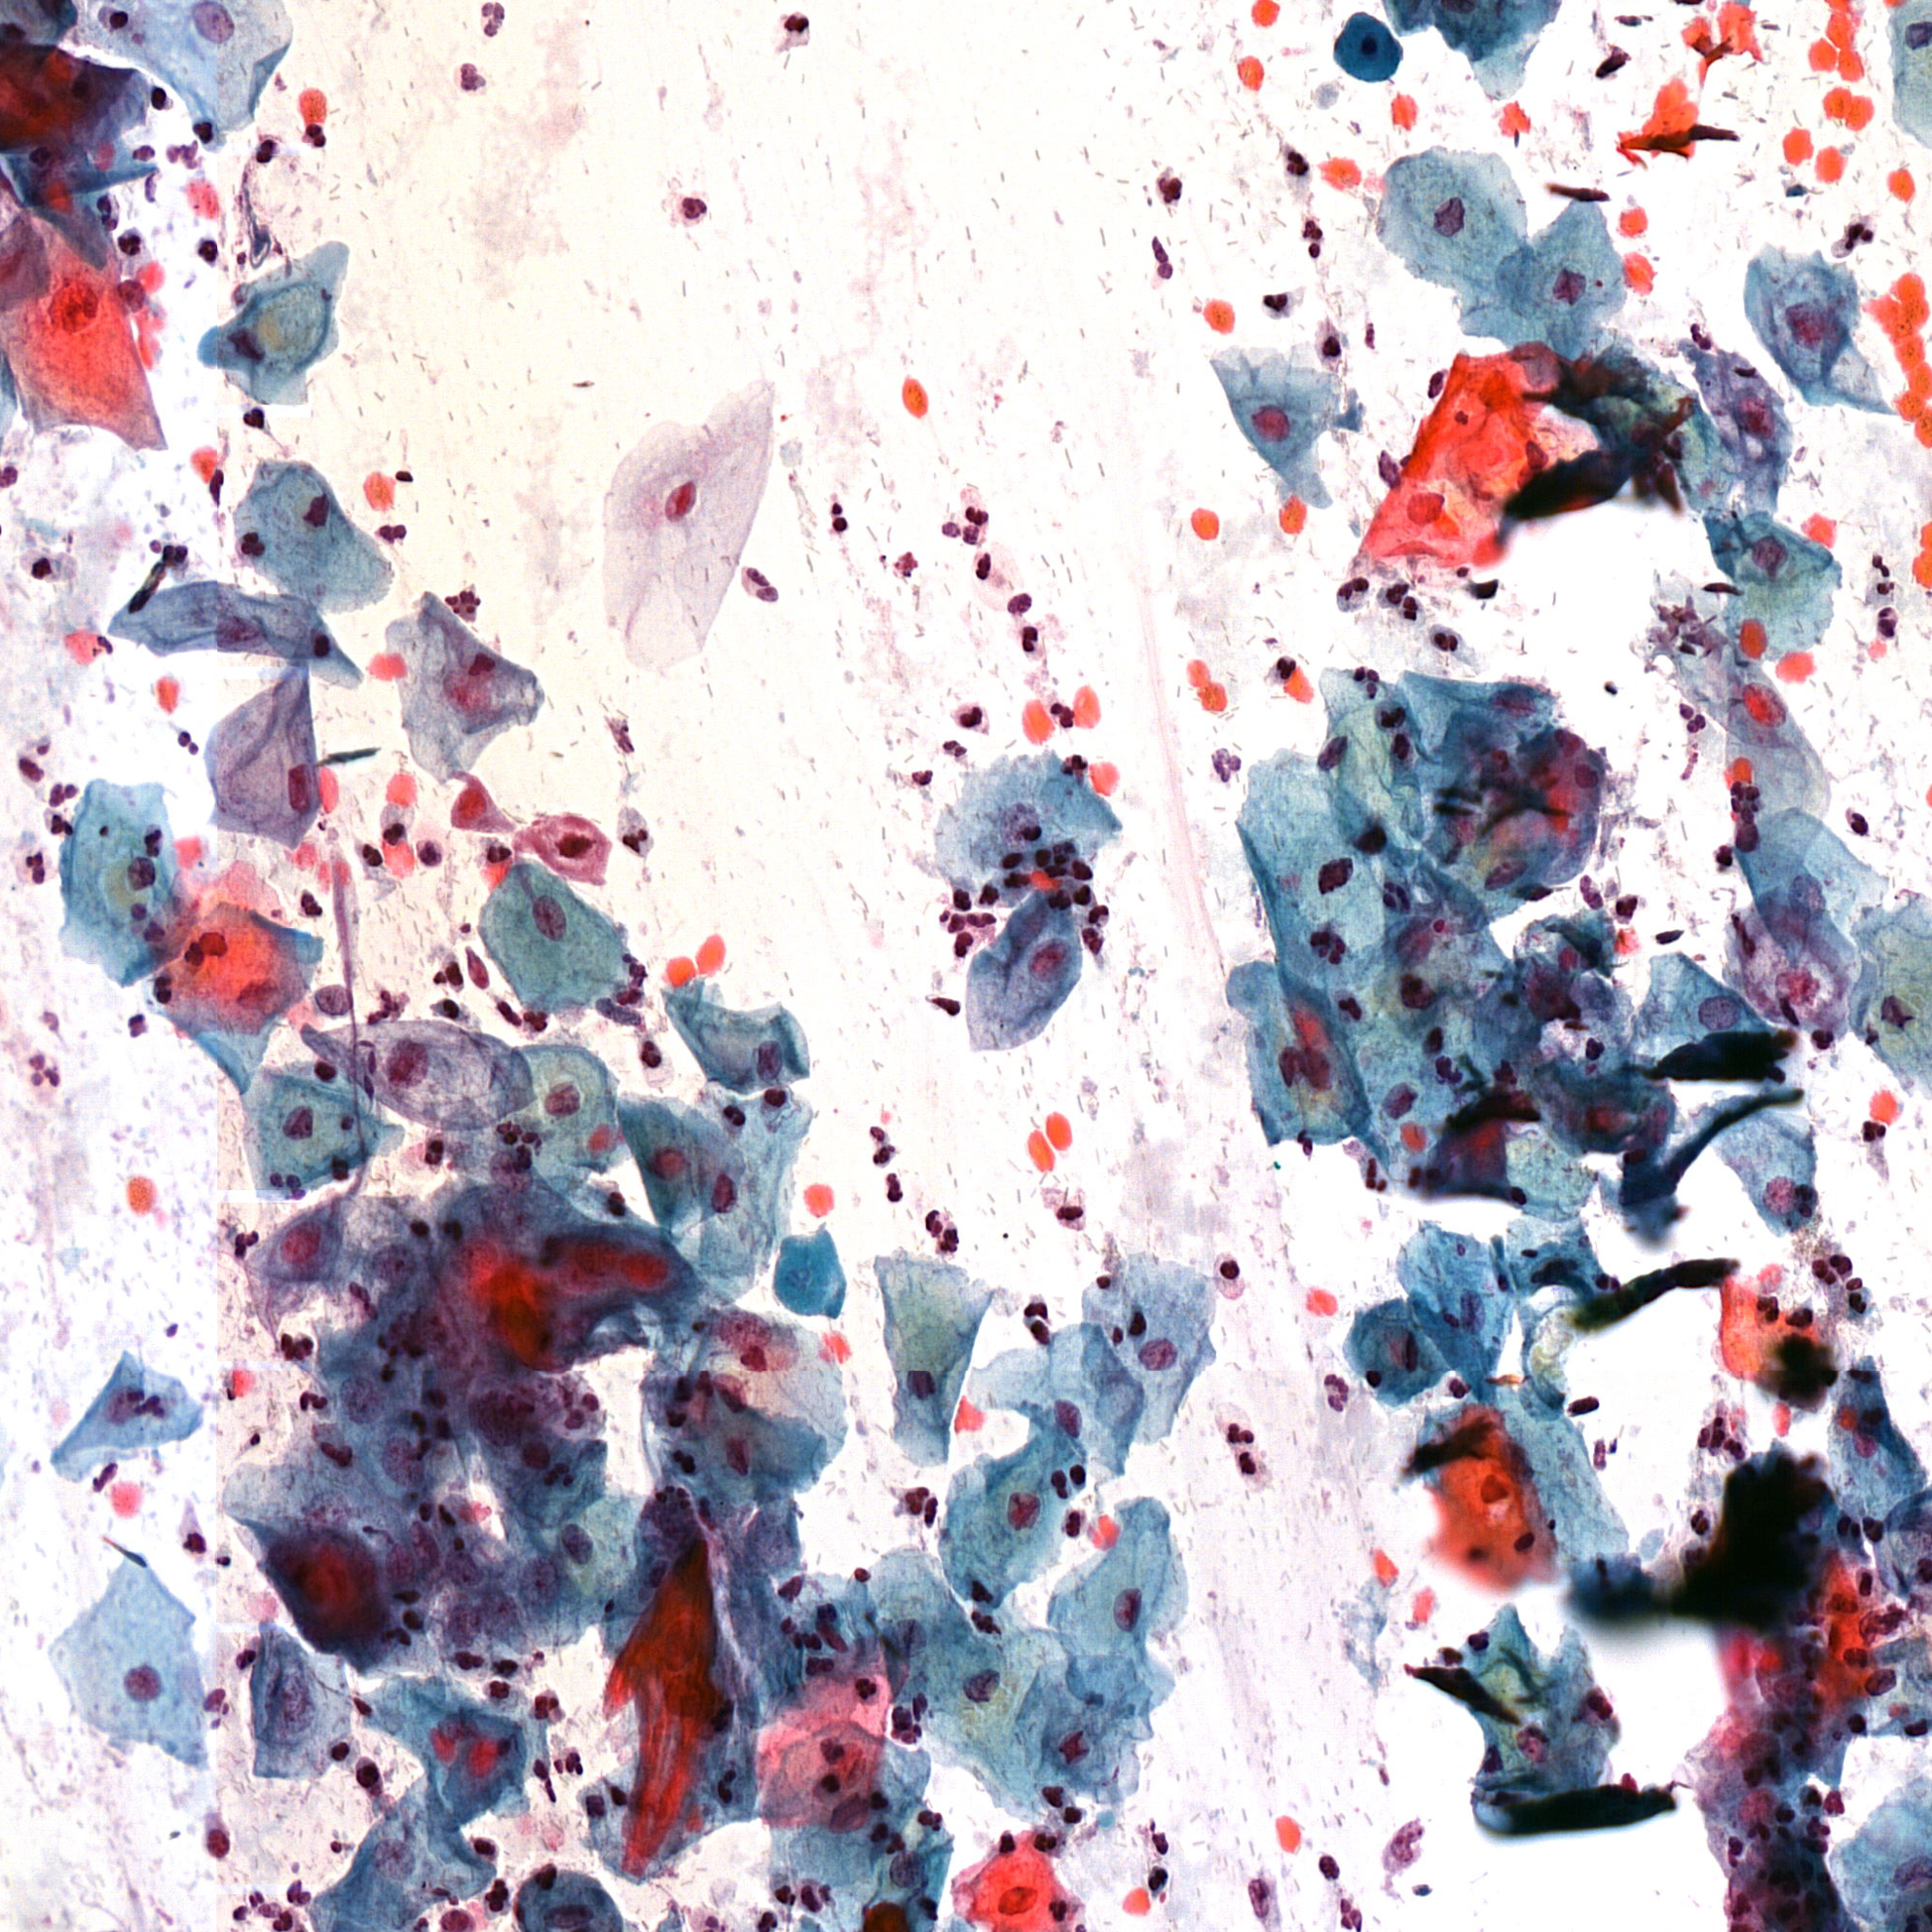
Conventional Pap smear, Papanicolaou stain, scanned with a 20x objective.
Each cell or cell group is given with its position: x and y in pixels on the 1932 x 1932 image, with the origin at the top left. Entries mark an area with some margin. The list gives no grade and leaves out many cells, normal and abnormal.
1. Normal cells (NILM): x=197, y=62
2. Normal cells (NILM): x=276, y=325
3. Abnormal cells (epithelial cell abnormality): x=1818, y=330
4. Normal cells (NILM): x=1282, y=429
5. Abnormal cells (epithelial cell abnormality): x=469, y=680
6. Abnormal cells (epithelial cell abnormality): x=1812, y=854
7. Normal cells (NILM): x=1024, y=901
8. Normal cells (NILM): x=202, y=924
9. Normal cells (NILM): x=558, y=941
10. Normal cells (NILM): x=315, y=1118
11. Normal cells (NILM): x=1810, y=1175
12. Normal cells (NILM): x=1439, y=1317
13. Normal cells (NILM): x=932, y=1356
14. Abnormal cells (epithelial cell abnormality): x=748, y=1413
15. Normal cells (NILM): x=1078, y=1427
16. Normal cells (NILM): x=135, y=1659